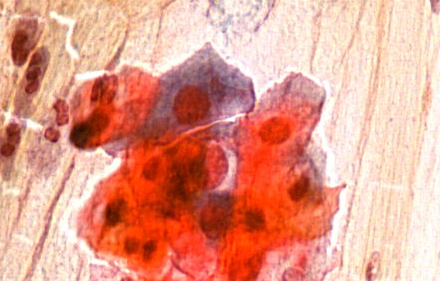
Conventional Pap smear, Papanicolaou stain, scanned with a 20x objective.
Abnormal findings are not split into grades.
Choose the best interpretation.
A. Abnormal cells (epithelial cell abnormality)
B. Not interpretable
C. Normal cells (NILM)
A. Abnormal cells (epithelial cell abnormality)